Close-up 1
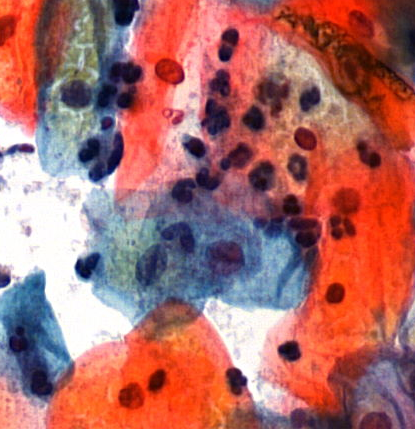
Digitized Pap smear, conventional preparation.
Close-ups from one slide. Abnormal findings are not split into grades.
Seen here: normal, NILM.
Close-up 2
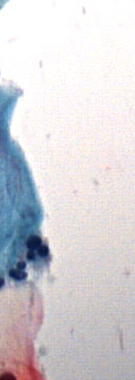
Interpretation: unsuitable for assessment.
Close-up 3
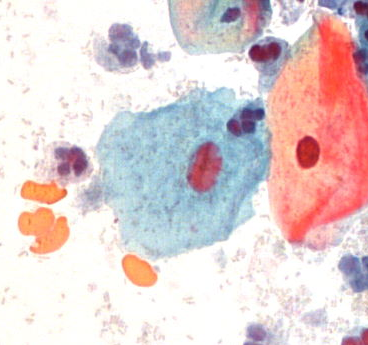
Normal, NILM.
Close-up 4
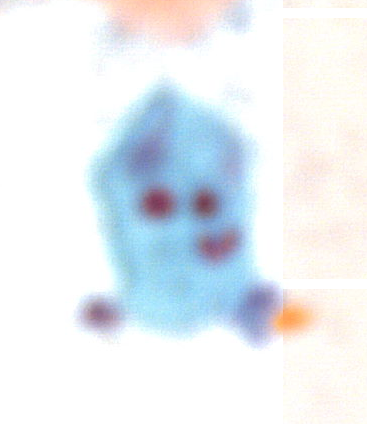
Interpretation: unsuitable for assessment.